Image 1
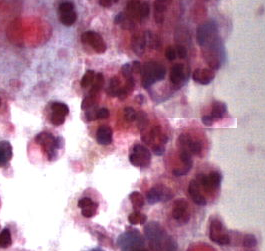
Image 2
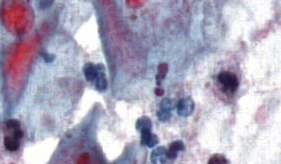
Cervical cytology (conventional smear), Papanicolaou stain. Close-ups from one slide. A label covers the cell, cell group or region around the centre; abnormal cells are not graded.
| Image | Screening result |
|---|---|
| 1 | unsuitable for assessment |
| 2 | unsuitable for assessment |